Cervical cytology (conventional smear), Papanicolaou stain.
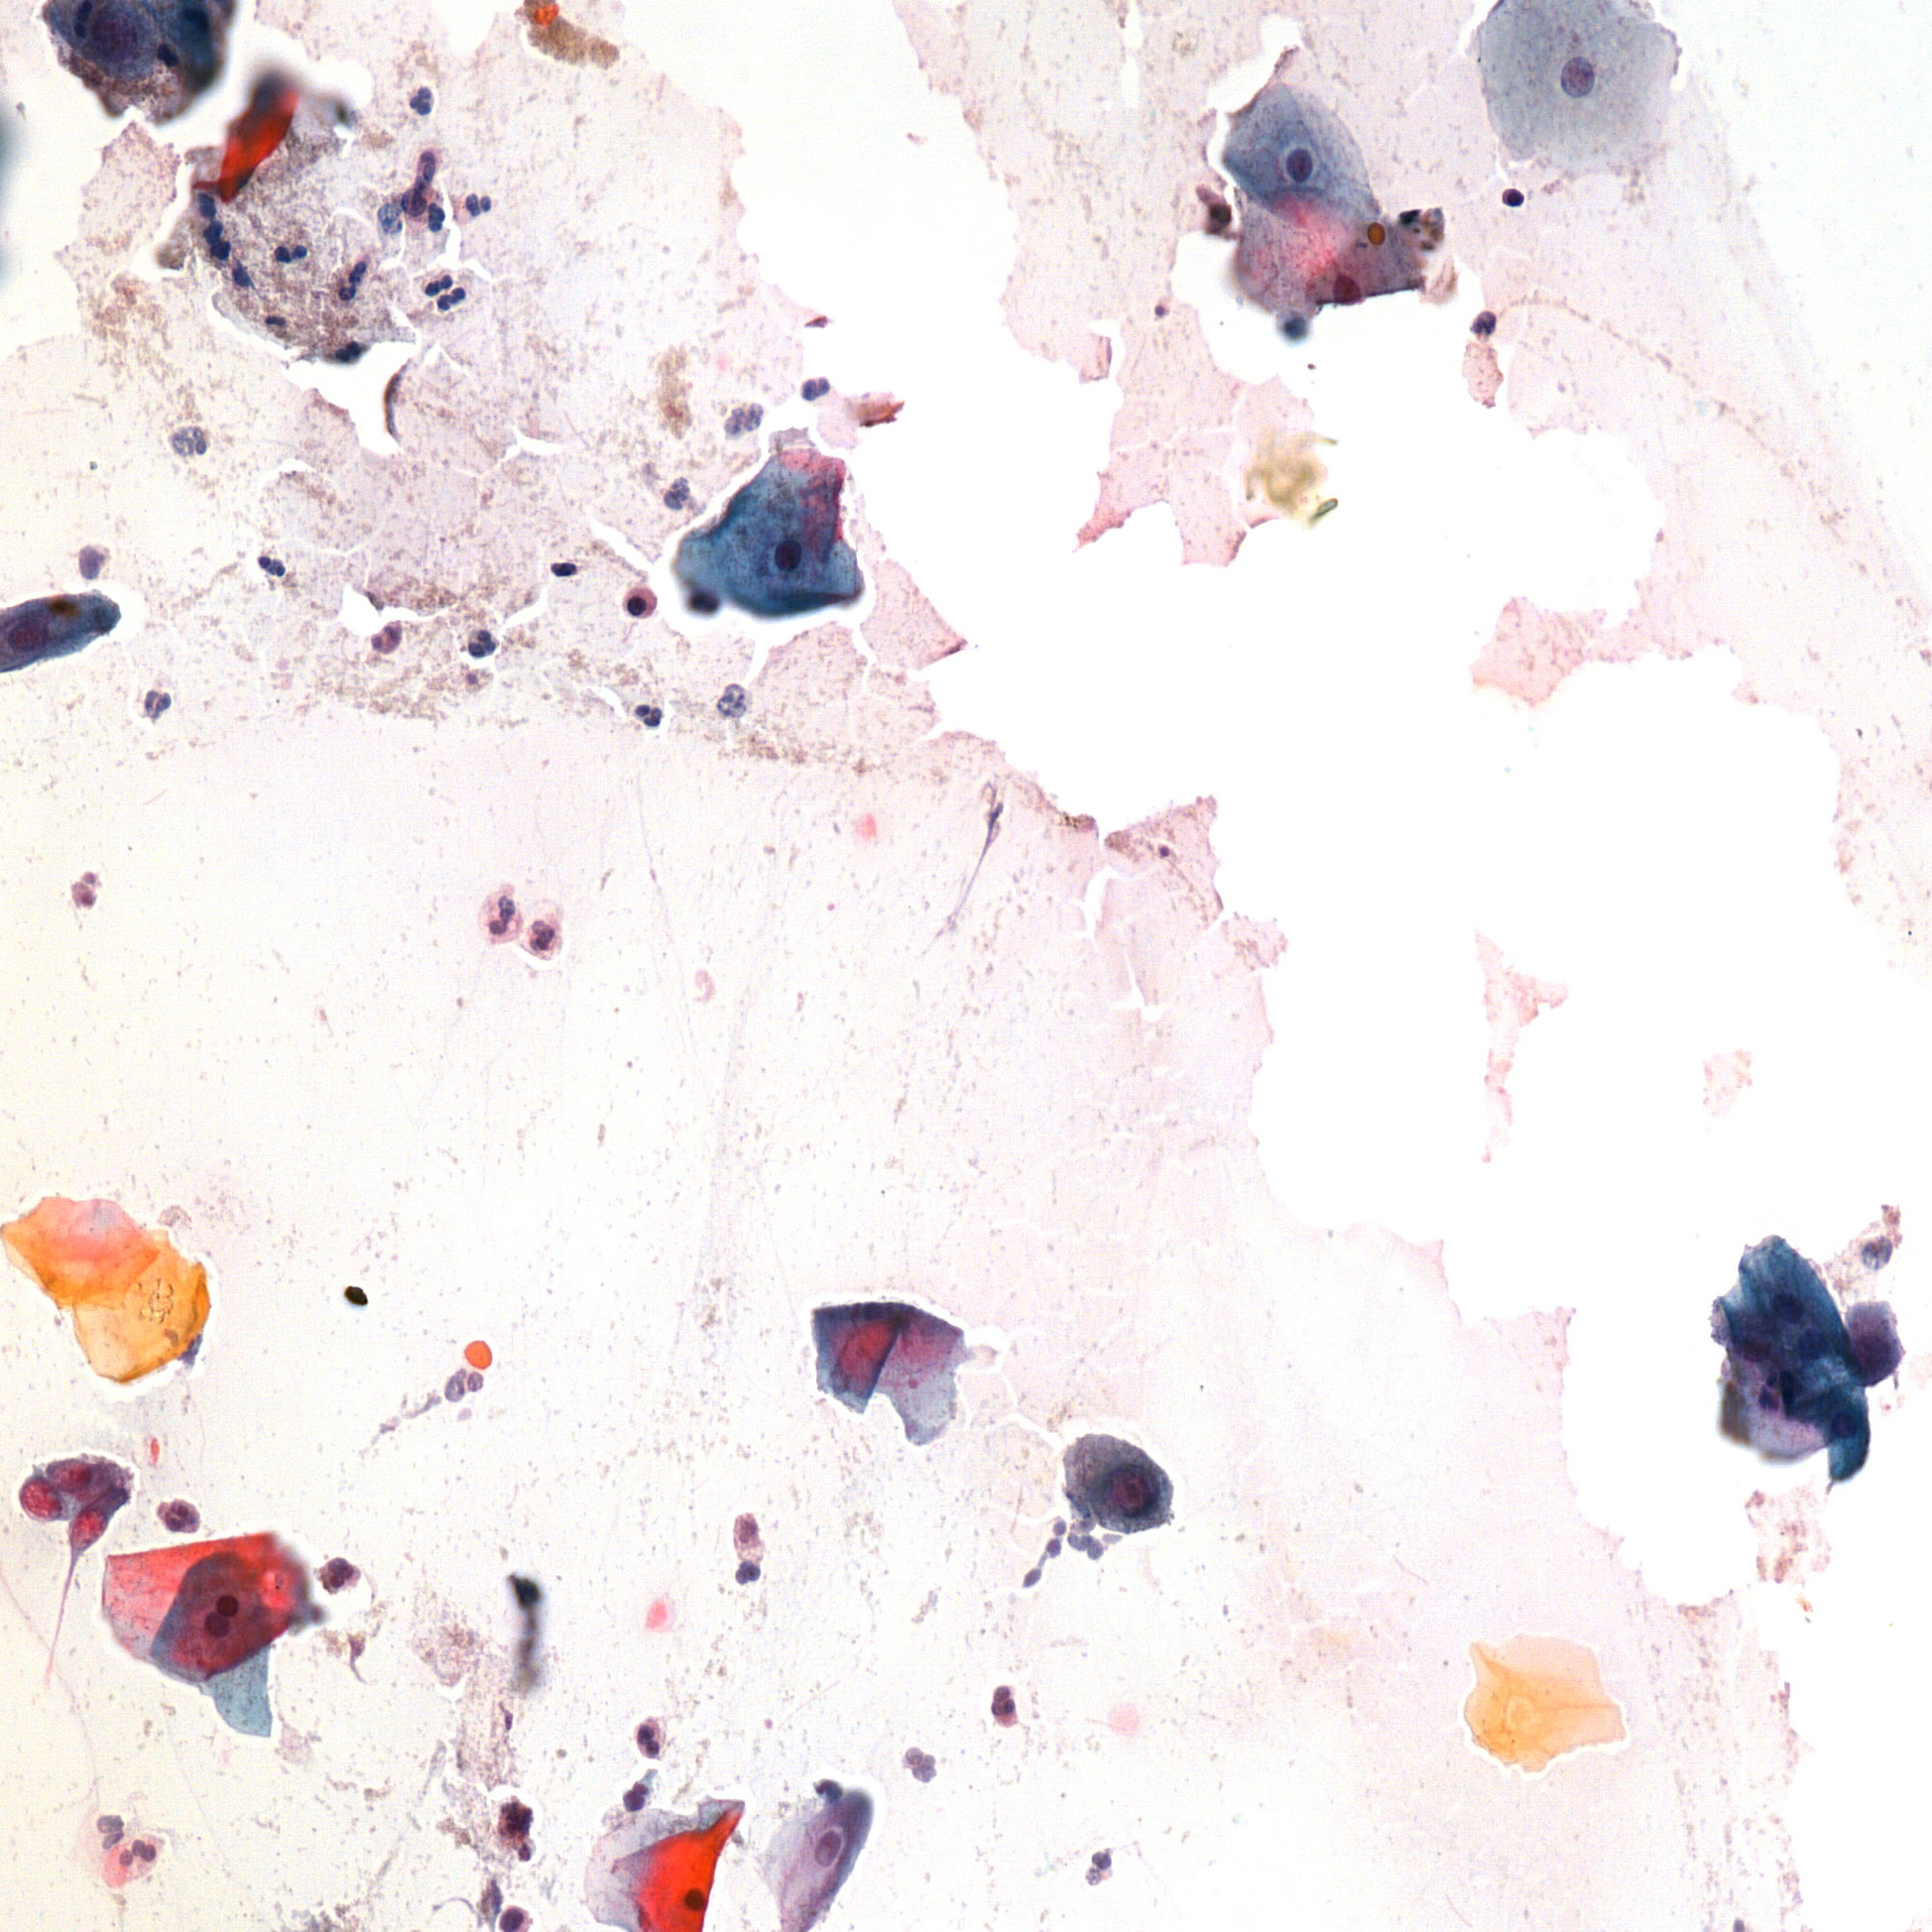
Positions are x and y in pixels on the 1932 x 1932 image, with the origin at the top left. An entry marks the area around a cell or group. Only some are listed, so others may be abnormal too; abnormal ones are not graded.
Negative for intraepithelial lesion or malignancy (NILM): x=1330, y=237; x=761, y=551; x=202, y=1631; x=680, y=1875